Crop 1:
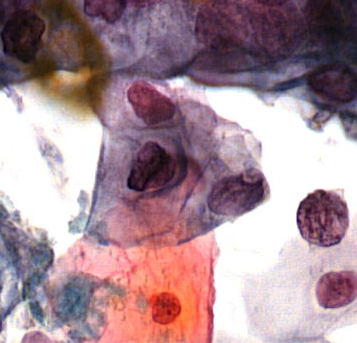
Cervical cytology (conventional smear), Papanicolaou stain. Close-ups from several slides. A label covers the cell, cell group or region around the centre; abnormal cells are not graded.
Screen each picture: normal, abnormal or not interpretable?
Abnormal epithelial cells.
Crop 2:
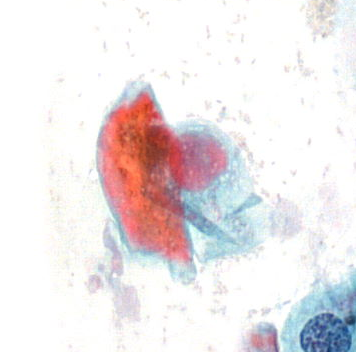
Classified as abnormal epithelial cells.
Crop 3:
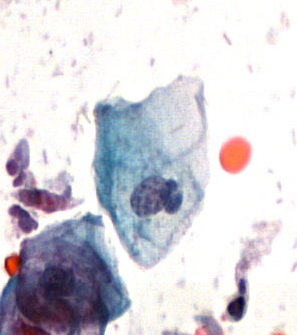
Normal, NILM.
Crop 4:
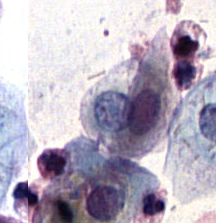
Interpretation: normal, NILM.